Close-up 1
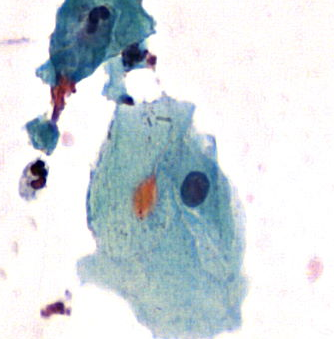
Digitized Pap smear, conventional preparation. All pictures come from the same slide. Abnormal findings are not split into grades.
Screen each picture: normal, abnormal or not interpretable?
Classified as normal, NILM.
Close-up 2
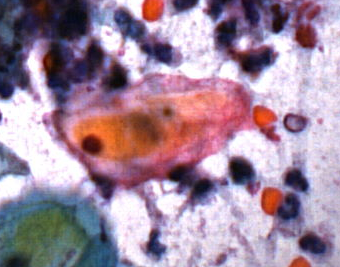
Classified as normal, NILM.
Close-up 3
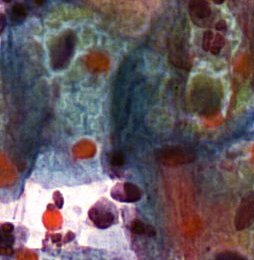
Seen here: normal, NILM.
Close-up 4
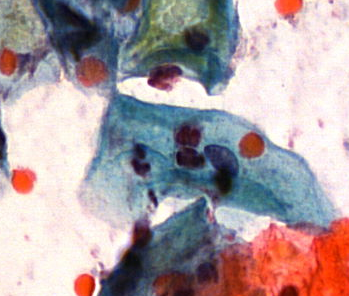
Normal, NILM.
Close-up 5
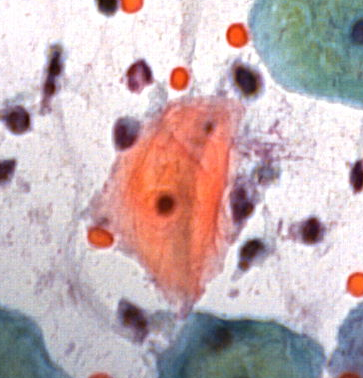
Read as normal, NILM.
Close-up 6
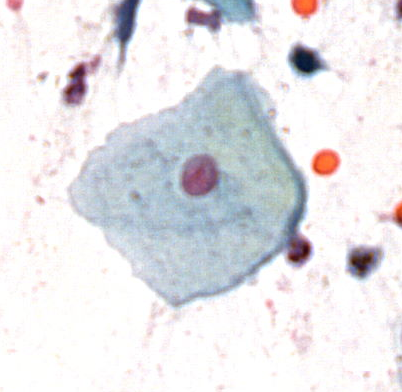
Classified as normal, NILM.
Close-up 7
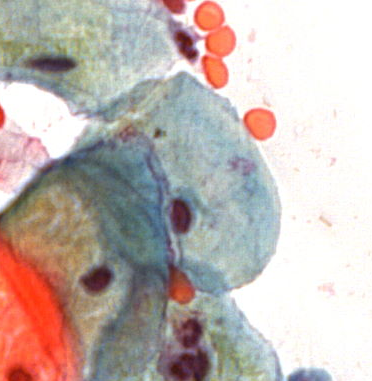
Normal, NILM.
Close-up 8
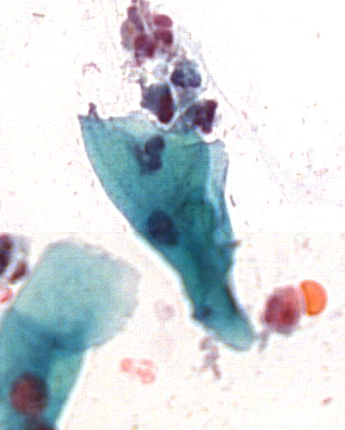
Classified as normal, NILM.